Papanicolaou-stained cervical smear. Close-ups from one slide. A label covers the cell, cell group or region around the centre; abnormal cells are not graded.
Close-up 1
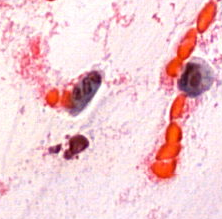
Read as not interpretable.
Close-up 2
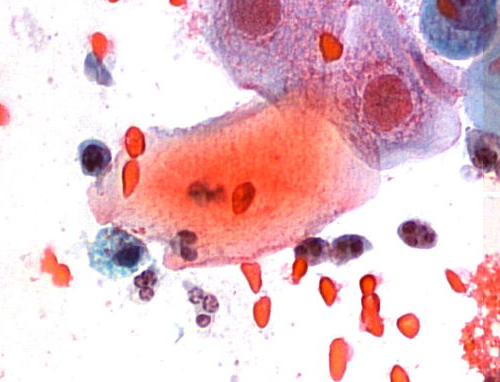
Interpretation: epithelial cell abnormality.
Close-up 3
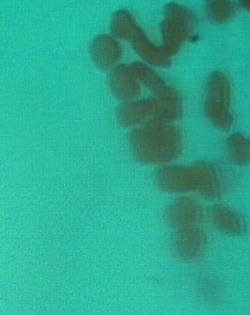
Classified as not interpretable.
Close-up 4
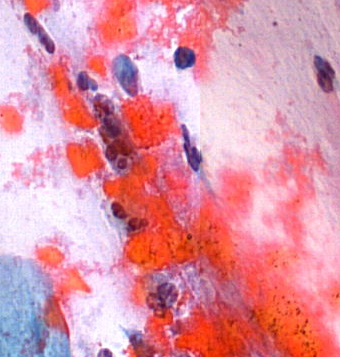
Seen here: not interpretable.
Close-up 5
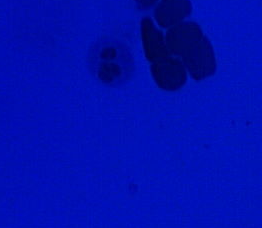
Classified as not interpretable.
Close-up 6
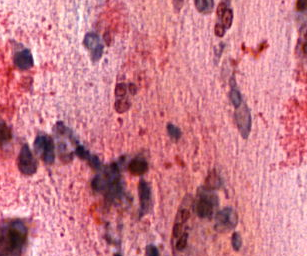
Classified as not interpretable.